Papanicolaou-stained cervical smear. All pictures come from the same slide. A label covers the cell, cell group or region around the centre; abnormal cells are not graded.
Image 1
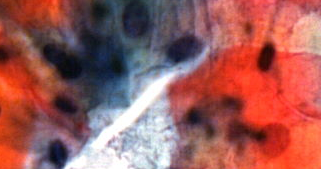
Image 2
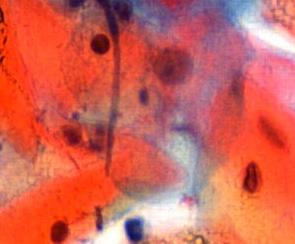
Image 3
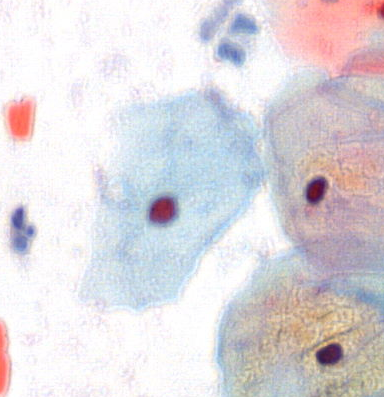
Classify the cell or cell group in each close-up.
Image 1: unsuitable for assessment
Image 2: unsuitable for assessment
Image 3: unsuitable for assessment